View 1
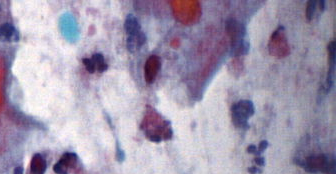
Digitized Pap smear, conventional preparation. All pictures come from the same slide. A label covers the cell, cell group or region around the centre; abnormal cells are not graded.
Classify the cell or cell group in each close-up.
Not interpretable.
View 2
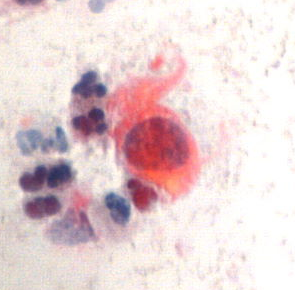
Seen here: abnormal epithelial cells.
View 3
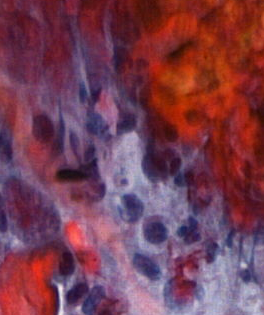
Read as not interpretable.
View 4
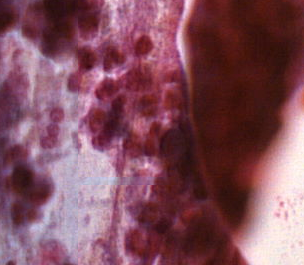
Classified as not interpretable.
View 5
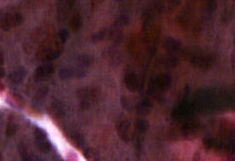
Not interpretable.
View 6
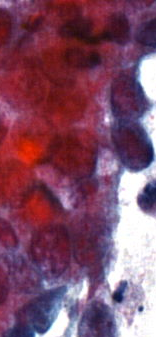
Classified as abnormal epithelial cells.
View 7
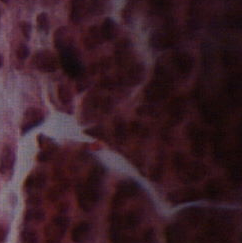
Classified as not interpretable.
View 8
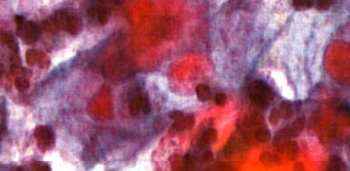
Not interpretable.